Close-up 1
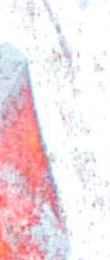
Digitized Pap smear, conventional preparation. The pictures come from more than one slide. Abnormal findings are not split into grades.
Read as unsuitable for assessment.
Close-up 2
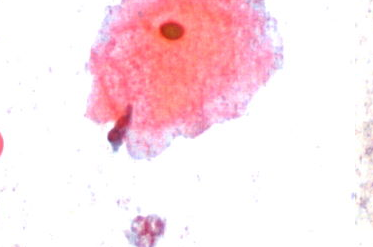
Unsuitable for assessment.
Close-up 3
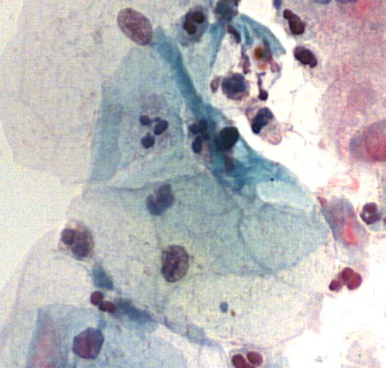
Interpretation: no epithelial abnormality (NILM).
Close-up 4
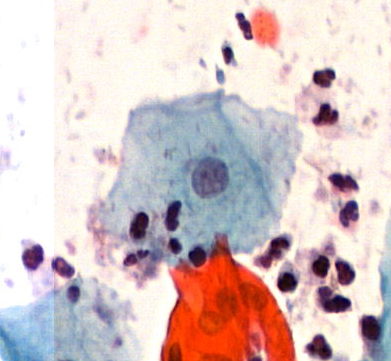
Read as no epithelial abnormality (NILM).
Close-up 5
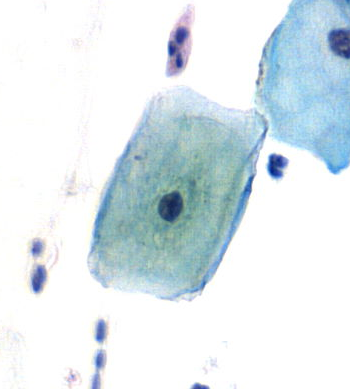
No epithelial abnormality (NILM).